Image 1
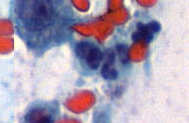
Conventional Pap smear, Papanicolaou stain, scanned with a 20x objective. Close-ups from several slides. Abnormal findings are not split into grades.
{"screening_result": "not interpretable"}
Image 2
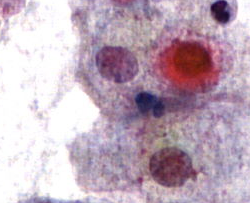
{"screening_result": "abnormal cells (epithelial cell abnormality)"}
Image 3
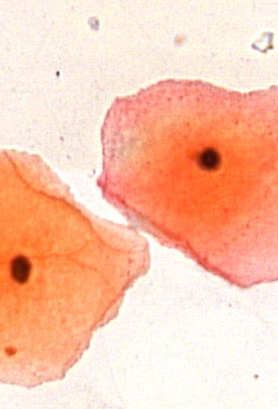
{"screening_result": "normal cells (NILM)"}
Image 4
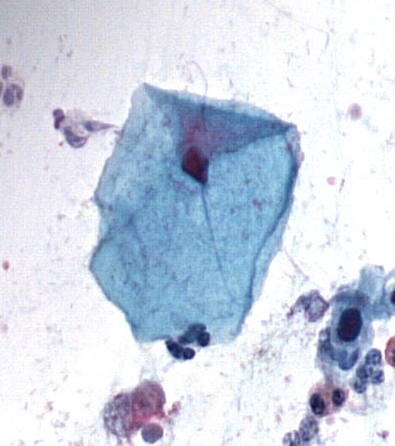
{"screening_result": "normal cells (NILM)"}
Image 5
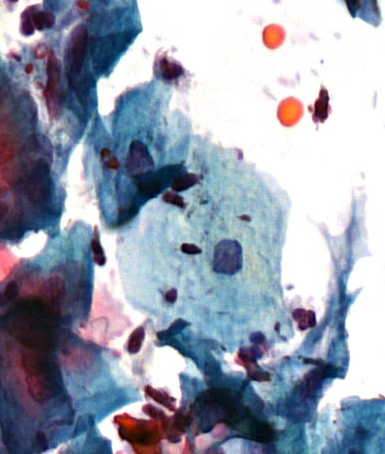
{"screening_result": "normal cells (NILM)"}
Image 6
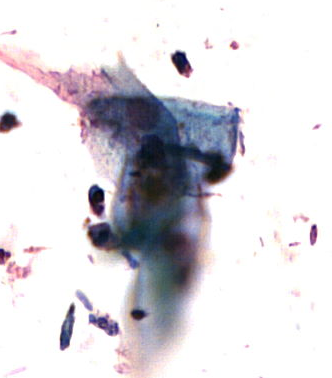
{"screening_result": "normal cells (NILM)"}